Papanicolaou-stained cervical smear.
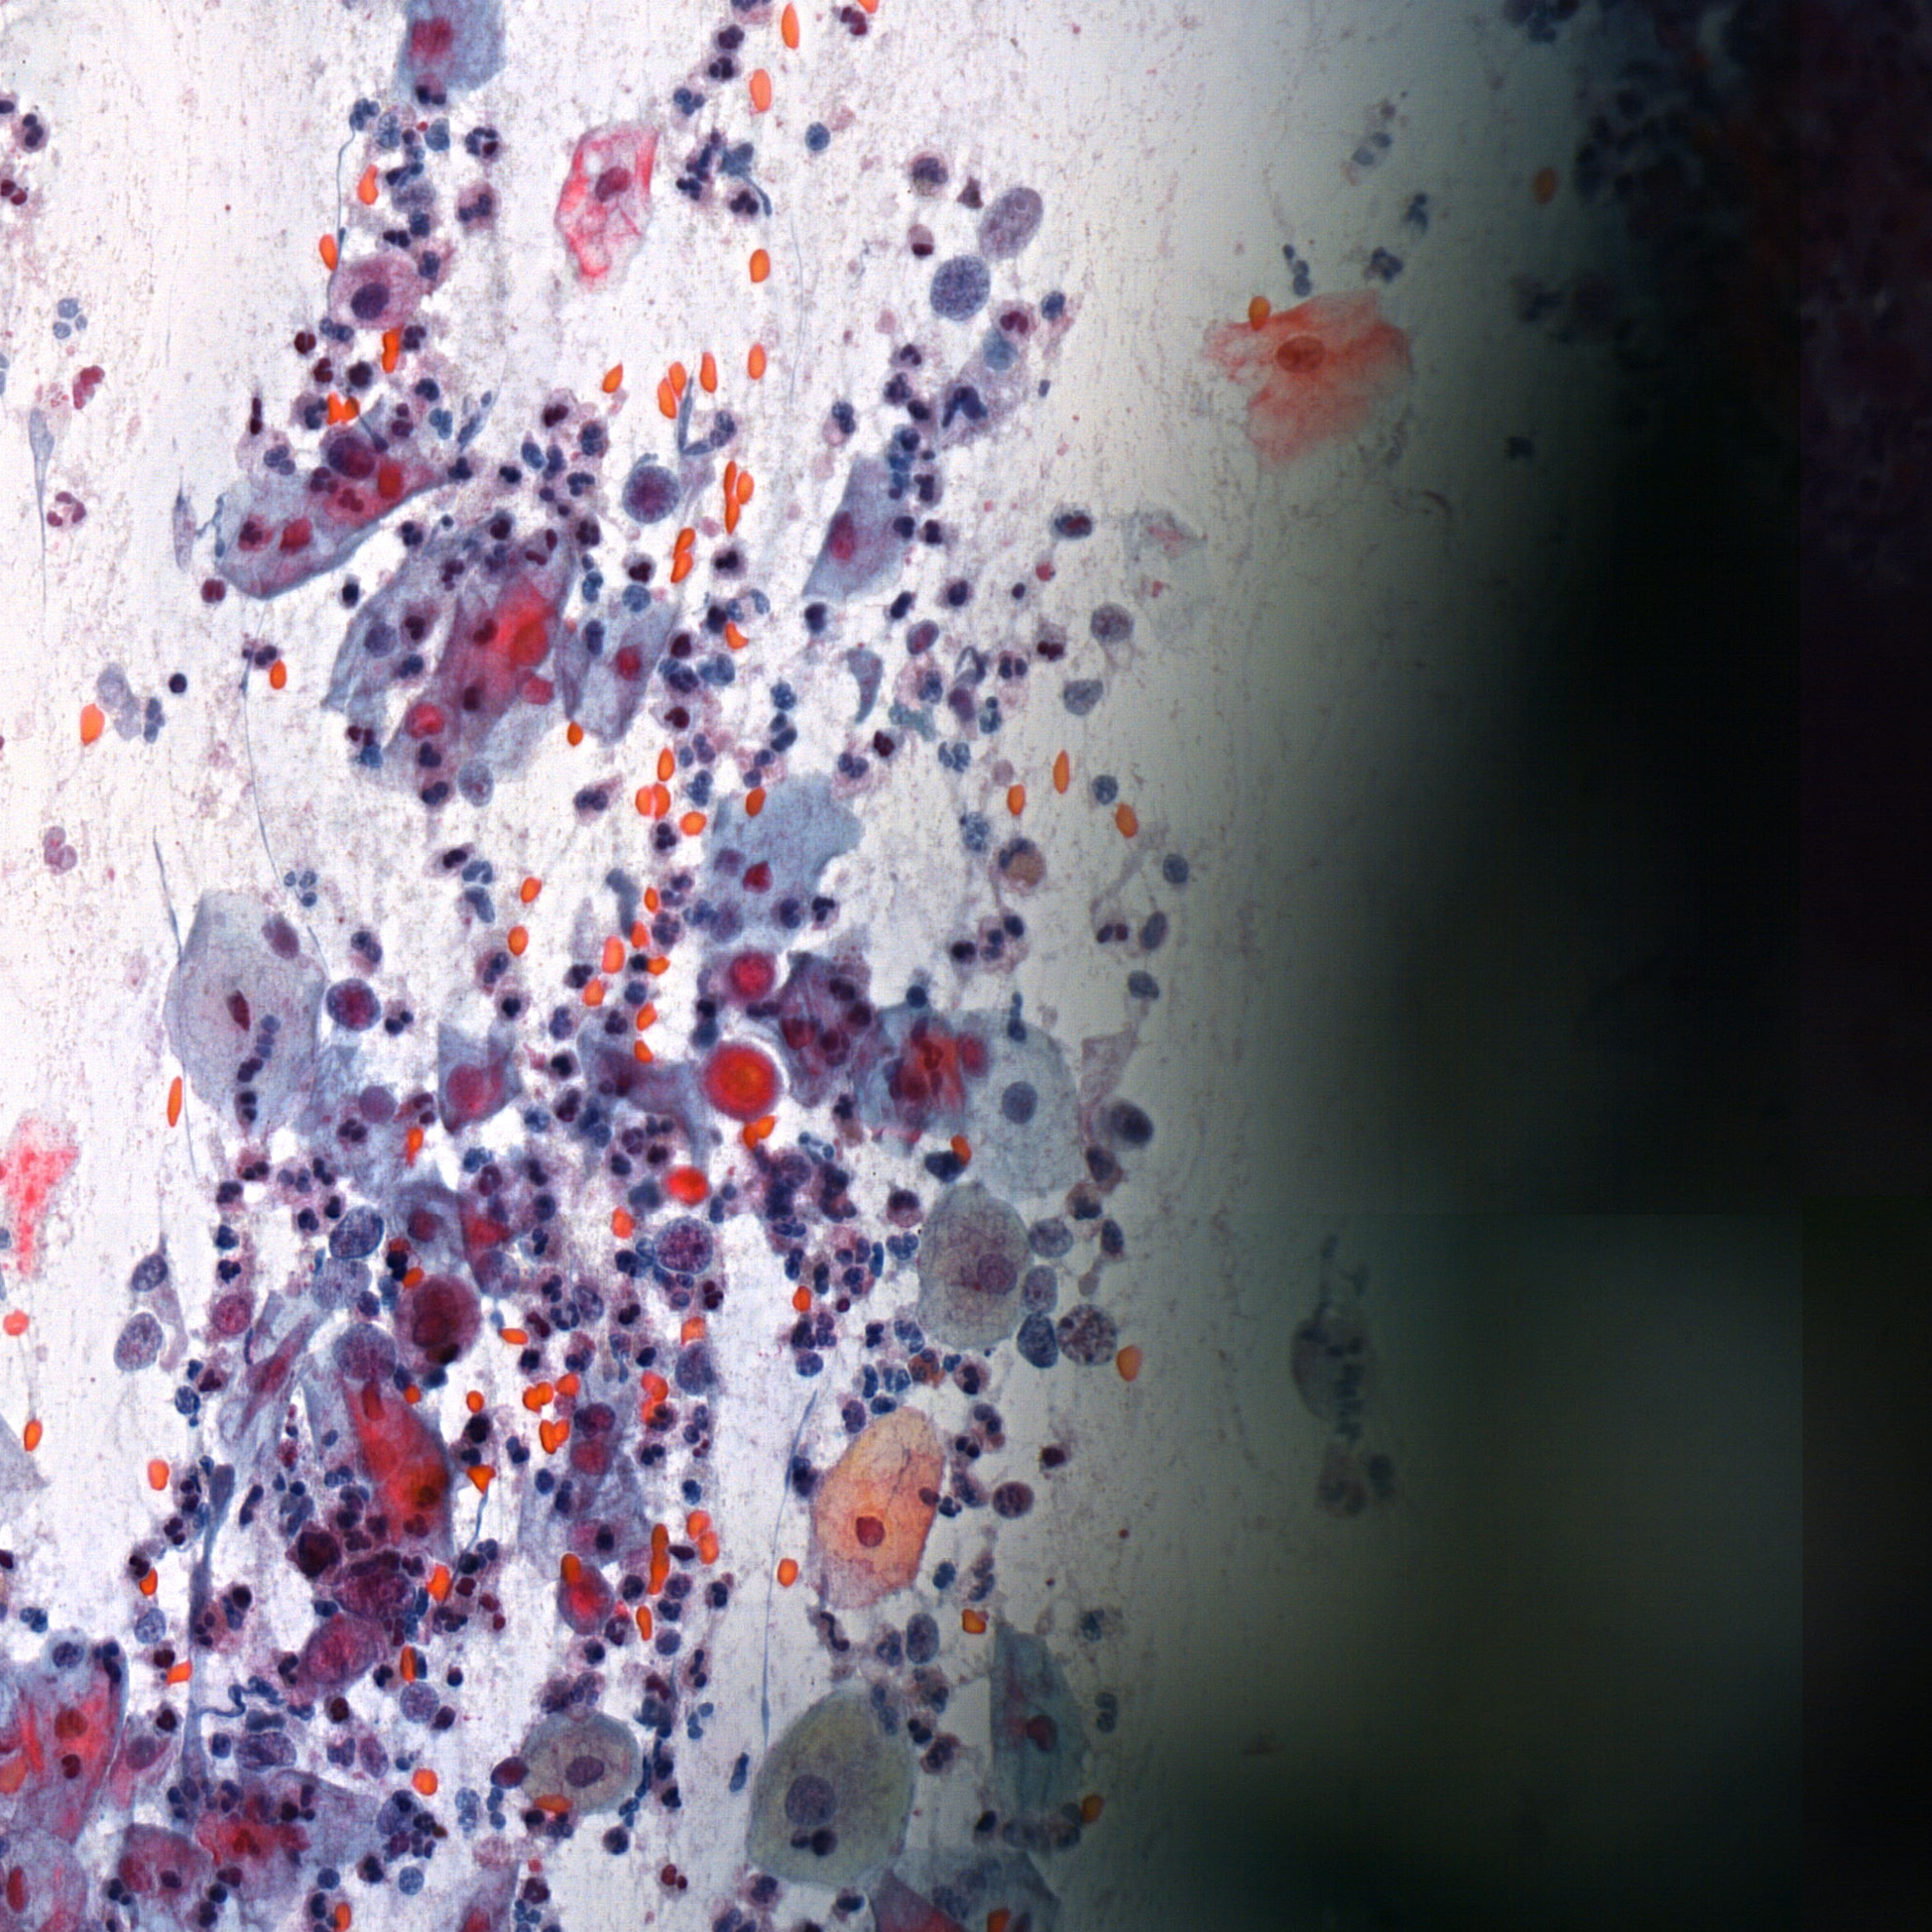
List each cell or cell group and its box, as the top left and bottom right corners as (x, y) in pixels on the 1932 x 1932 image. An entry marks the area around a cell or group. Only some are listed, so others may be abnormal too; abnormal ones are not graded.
- (470, 25), (755, 371): abnormal epithelial cells
- (421, 1345), (738, 1648): no epithelial abnormality (NILM)